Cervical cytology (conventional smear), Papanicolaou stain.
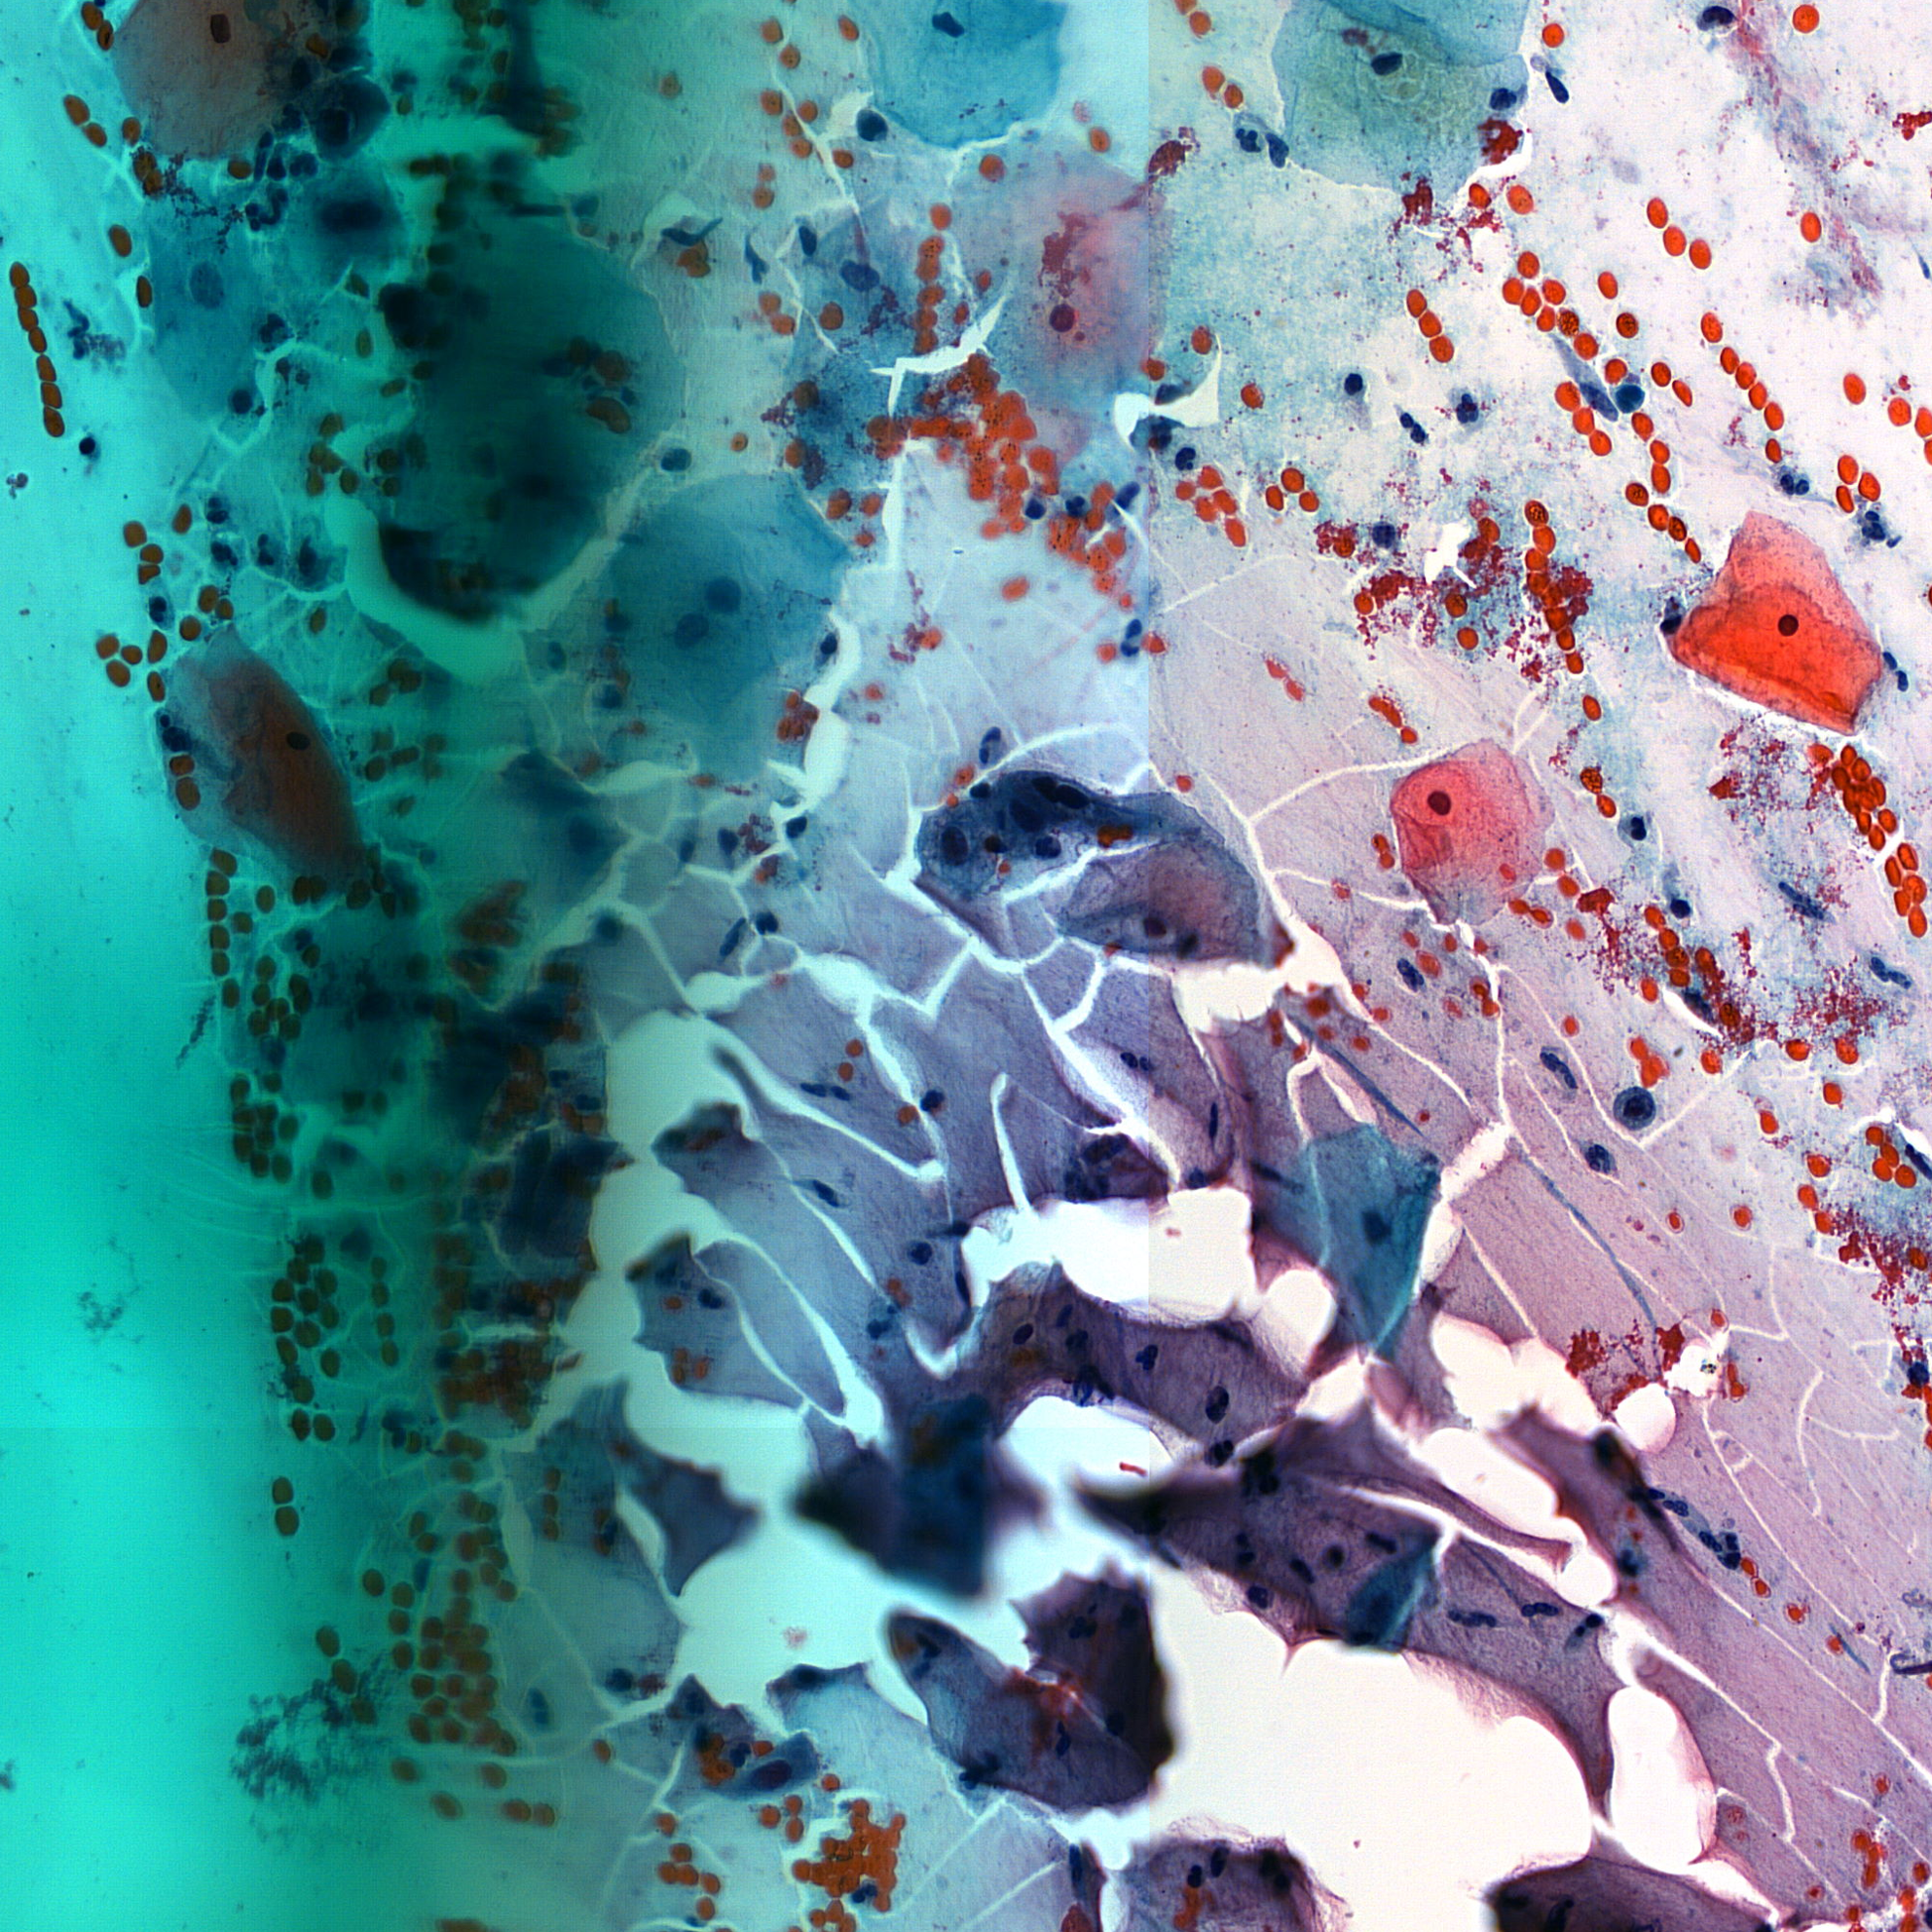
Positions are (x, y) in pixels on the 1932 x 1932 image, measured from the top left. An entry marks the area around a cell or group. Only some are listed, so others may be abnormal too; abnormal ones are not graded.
Normal cells (NILM) at (985, 71)
Normal cells (NILM) at (1404, 116)
Normal cells (NILM) at (858, 272)
Abnormal epithelial cells at (1024, 812)
Abnormal epithelial cells at (1113, 895)
Not interpretable at (471, 1099)
Normal cells (NILM) at (1213, 1383)
Not interpretable at (1691, 1603)
Normal cells (NILM) at (1473, 1609)
Normal cells (NILM) at (848, 1730)